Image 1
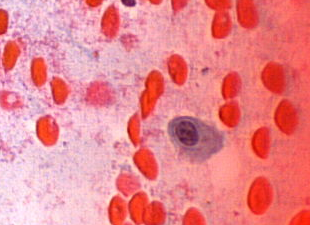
Cervical cytology (conventional smear), Papanicolaou stain.
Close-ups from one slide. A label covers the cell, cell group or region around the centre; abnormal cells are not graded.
Seen here: normal, NILM.
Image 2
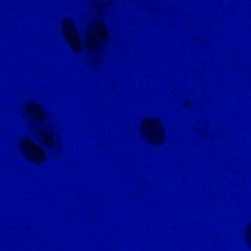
Read as unsuitable for assessment.
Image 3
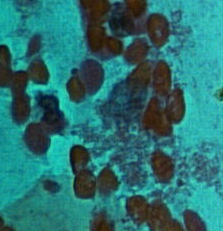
Classified as unsuitable for assessment.
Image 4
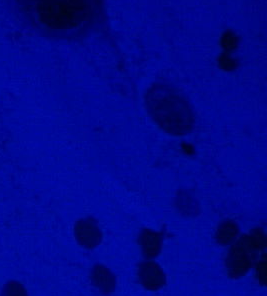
Classified as unsuitable for assessment.